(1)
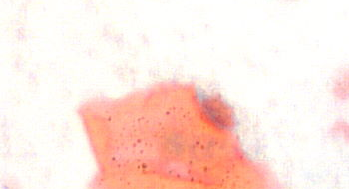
Cervical cytology (conventional smear), Papanicolaou stain.
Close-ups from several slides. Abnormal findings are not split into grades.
Classified as unsuitable for assessment.
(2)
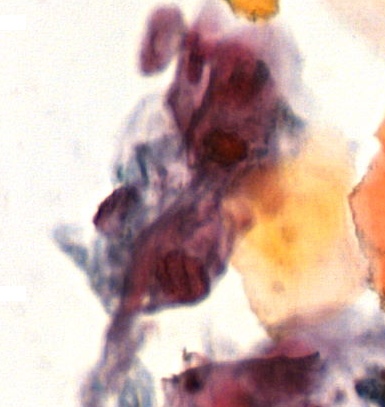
Read as epithelial cell abnormality.
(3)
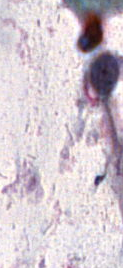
Interpretation: unsuitable for assessment.
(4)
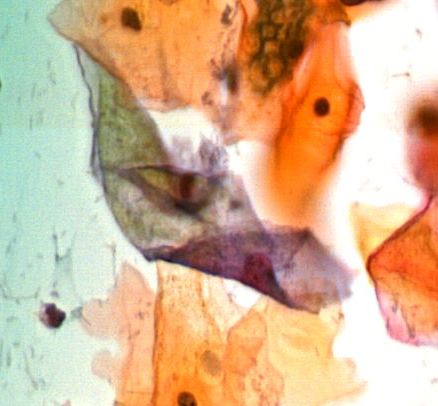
Interpretation: normal, NILM.
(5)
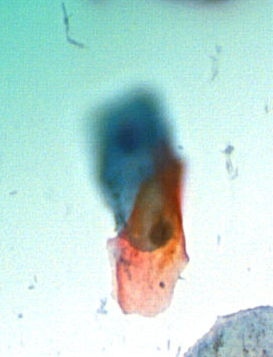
Unsuitable for assessment.